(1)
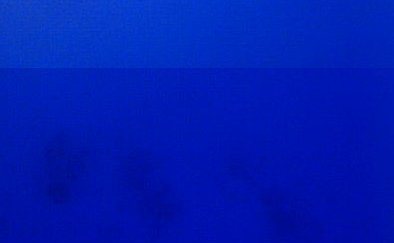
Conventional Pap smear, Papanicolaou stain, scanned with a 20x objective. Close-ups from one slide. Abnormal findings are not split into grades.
Screening result: unsuitable for assessment
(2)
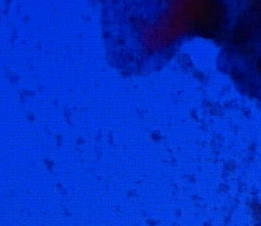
Screening result: unsuitable for assessment
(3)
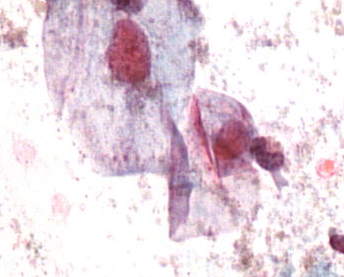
Screening result: abnormal epithelial cells
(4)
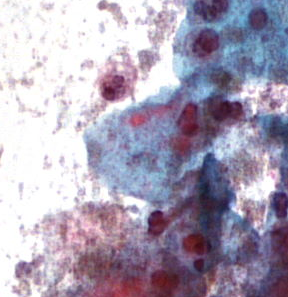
Screening result: unsuitable for assessment